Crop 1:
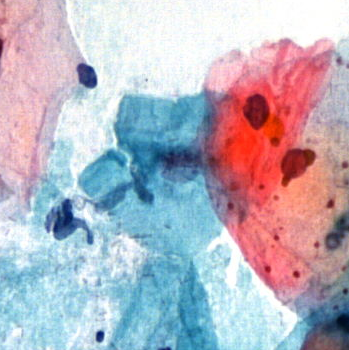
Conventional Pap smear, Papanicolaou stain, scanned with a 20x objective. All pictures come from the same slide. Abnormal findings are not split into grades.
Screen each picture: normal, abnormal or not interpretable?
No epithelial abnormality (NILM).
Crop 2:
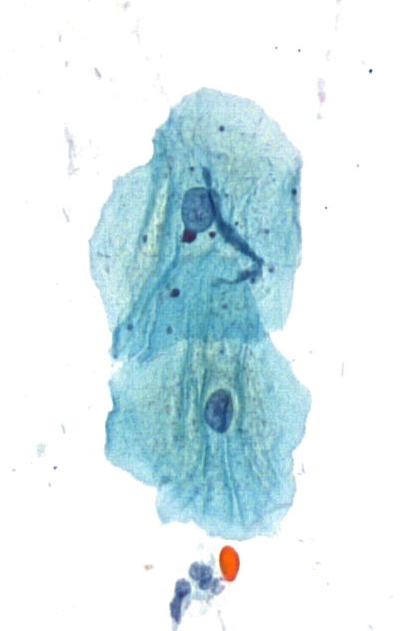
Interpretation: no epithelial abnormality (NILM).
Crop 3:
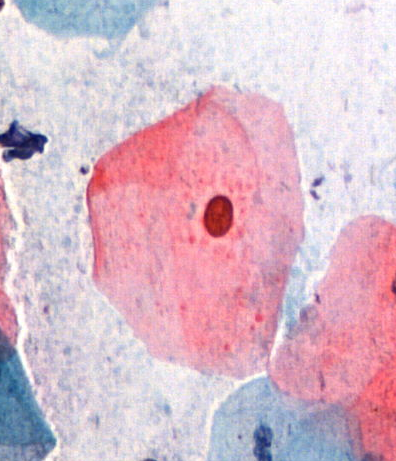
Classified as no epithelial abnormality (NILM).
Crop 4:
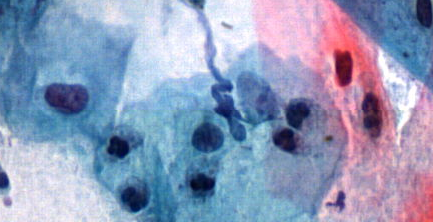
Read as no epithelial abnormality (NILM).